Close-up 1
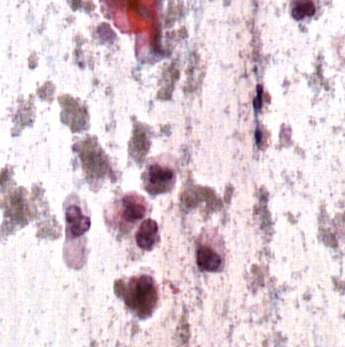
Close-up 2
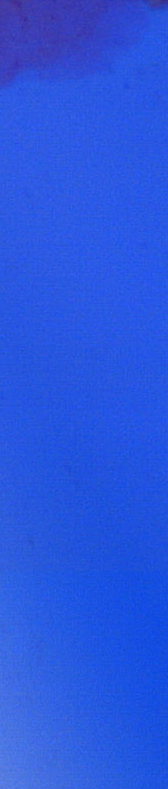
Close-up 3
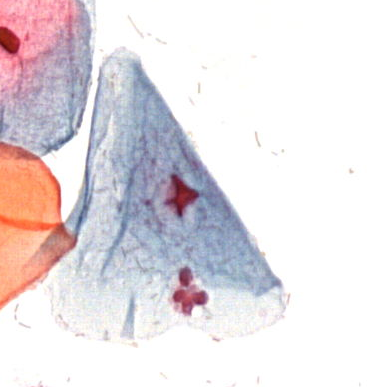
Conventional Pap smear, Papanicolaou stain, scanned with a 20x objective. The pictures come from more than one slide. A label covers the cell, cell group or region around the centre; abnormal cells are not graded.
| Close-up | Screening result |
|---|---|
| 1 | not suitable for evaluation |
| 2 | not suitable for evaluation |
| 3 | negative for intraepithelial lesion or malignancy (NILM) |